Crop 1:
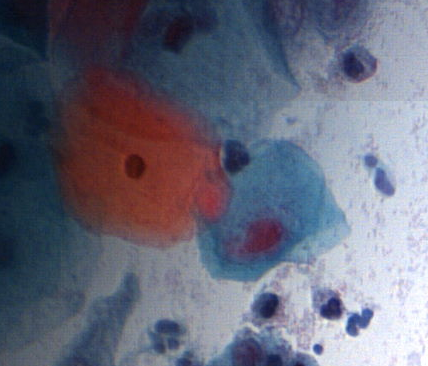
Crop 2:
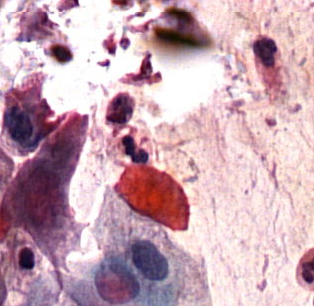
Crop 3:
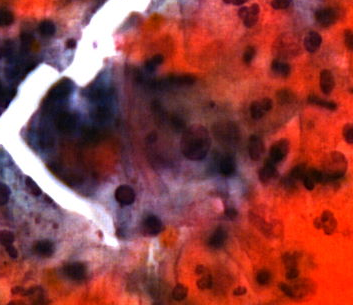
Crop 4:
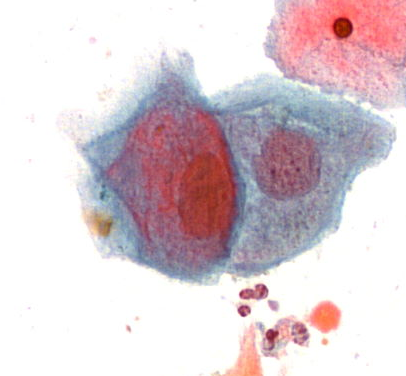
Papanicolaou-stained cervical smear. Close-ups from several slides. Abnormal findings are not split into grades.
Crop 1: normal, NILM
Crop 2: epithelial cell abnormality
Crop 3: unsuitable for assessment
Crop 4: epithelial cell abnormality